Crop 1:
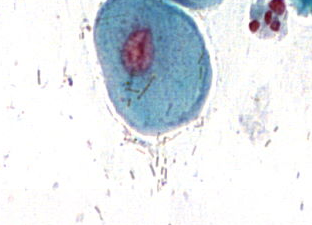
Conventional Pap smear, Papanicolaou stain, scanned with a 20x objective.
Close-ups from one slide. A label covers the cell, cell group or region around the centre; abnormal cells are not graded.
Screening result: normal, NILM
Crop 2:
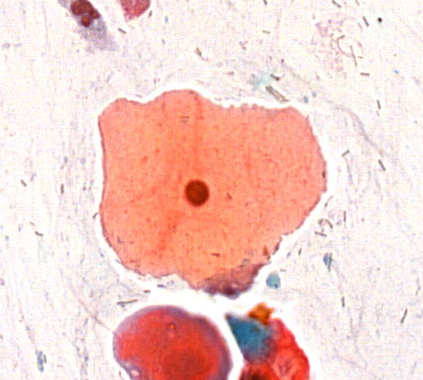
Screening result: normal, NILM
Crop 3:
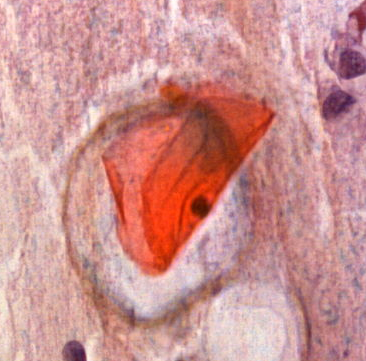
Screening result: normal, NILM
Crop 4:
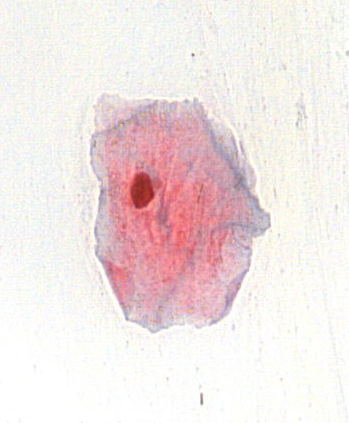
Screening result: normal, NILM
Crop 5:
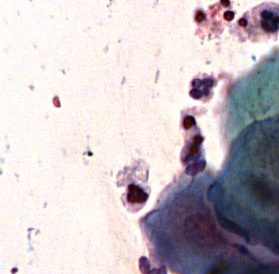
Screening result: normal, NILM